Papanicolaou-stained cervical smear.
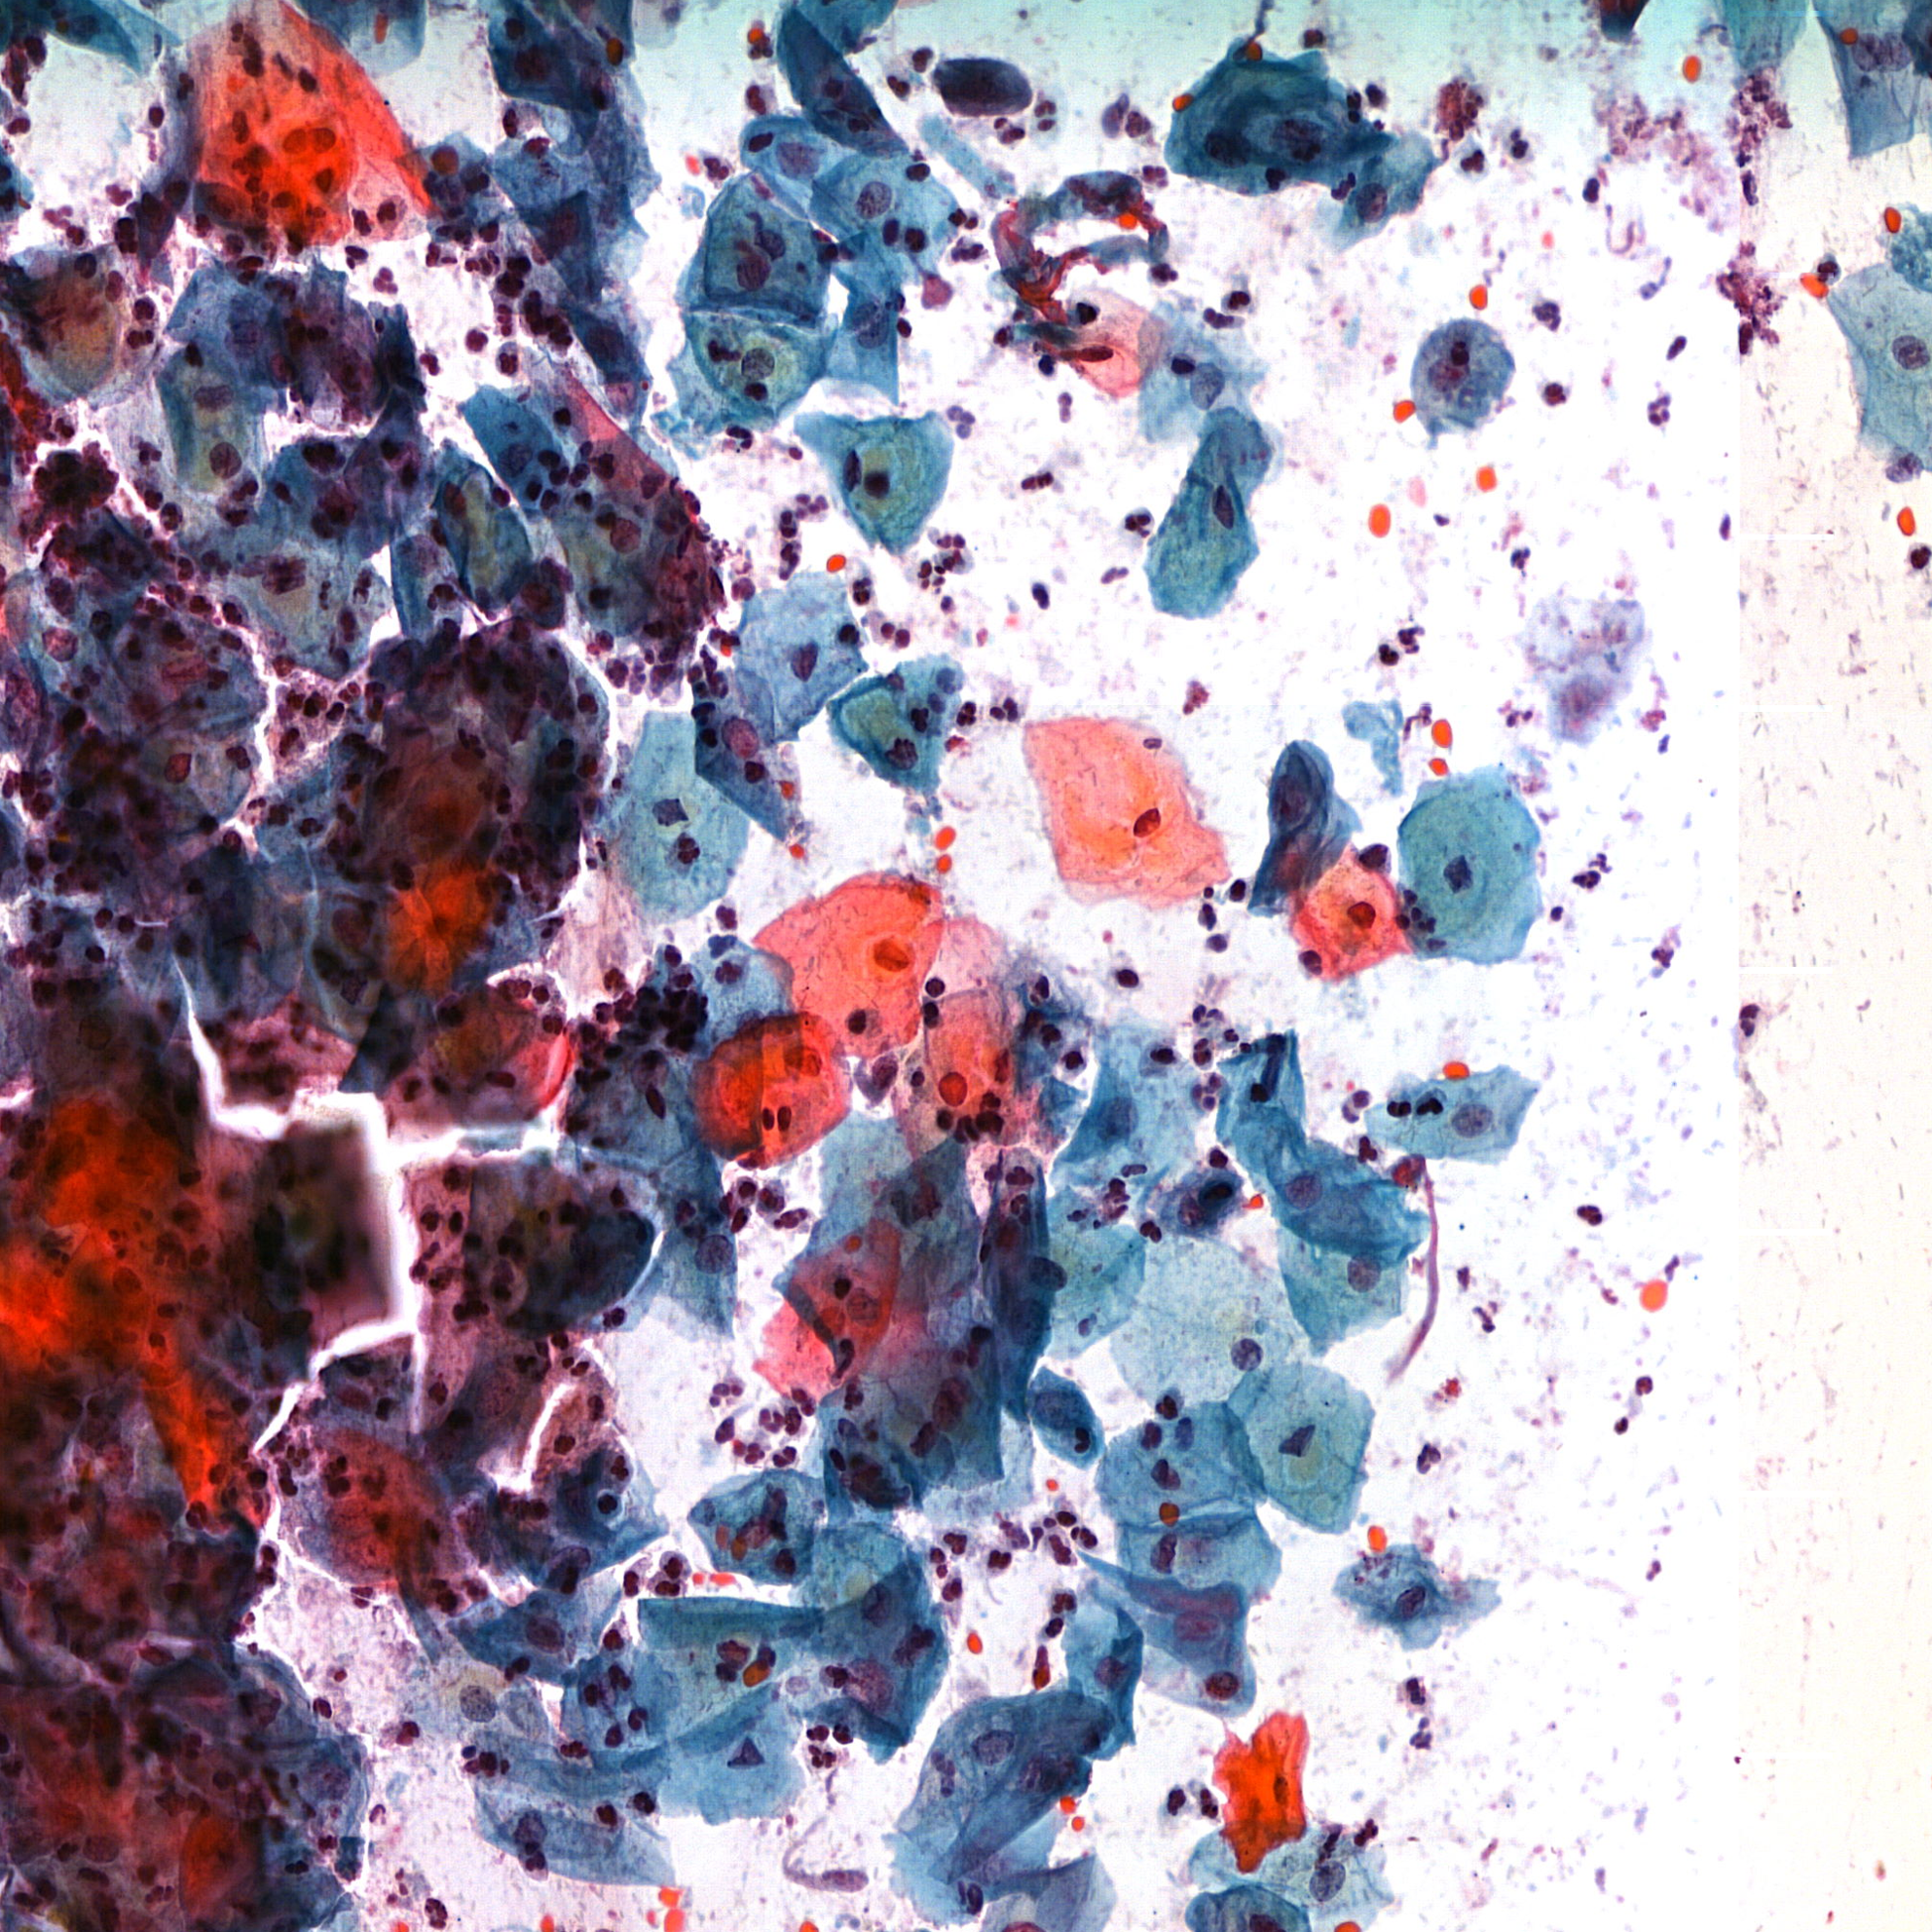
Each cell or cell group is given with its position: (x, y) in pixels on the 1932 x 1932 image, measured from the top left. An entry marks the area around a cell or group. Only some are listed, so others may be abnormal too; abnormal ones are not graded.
Epithelial cell abnormality: (1301, 165); (819, 260)
No epithelial abnormality (NILM): (1462, 377); (881, 483); (1464, 865); (1141, 1106); (1454, 1116); (1418, 1595); (1291, 1885)
Not interpretable: (310, 305)